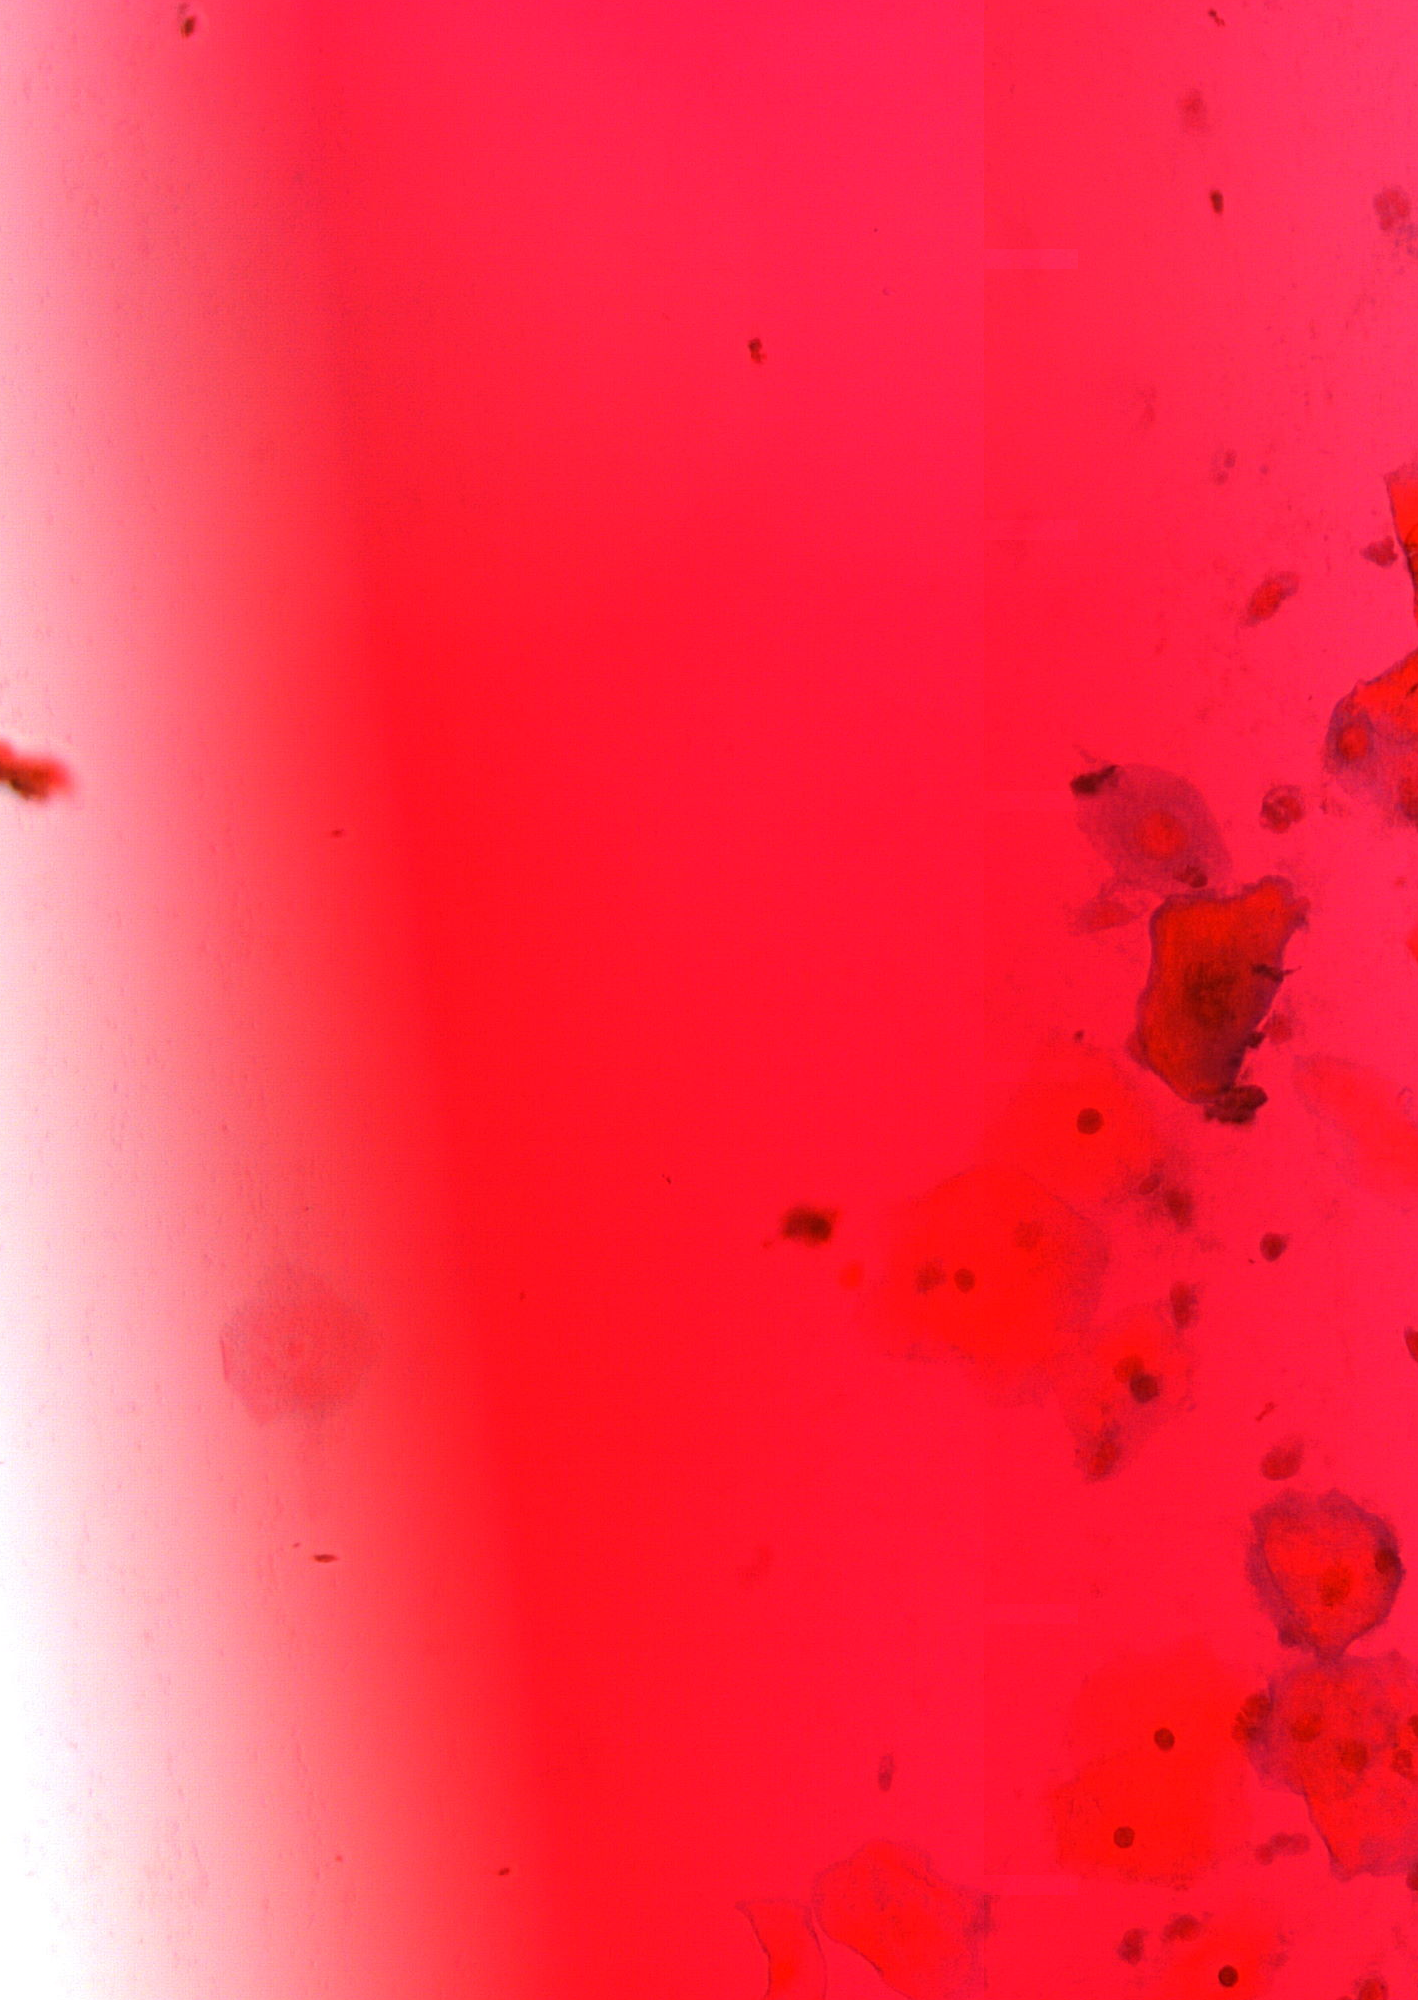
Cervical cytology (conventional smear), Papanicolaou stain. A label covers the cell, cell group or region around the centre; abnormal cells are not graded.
Screening result: not interpretable